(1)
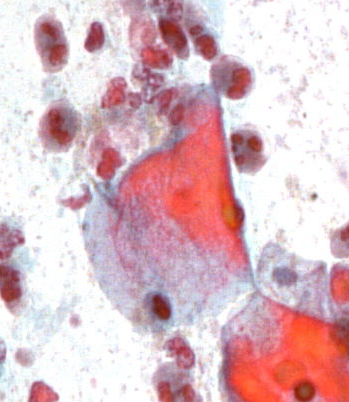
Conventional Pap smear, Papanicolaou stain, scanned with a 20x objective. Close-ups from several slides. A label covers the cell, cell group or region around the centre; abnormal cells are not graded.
{"screening_result": "not interpretable"}
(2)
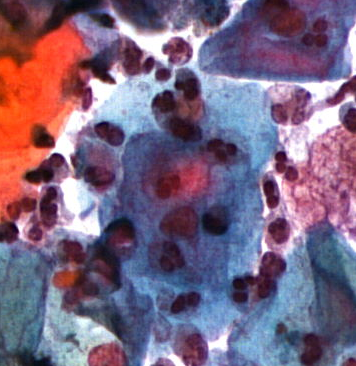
{"screening_result": "normal cells (NILM)"}
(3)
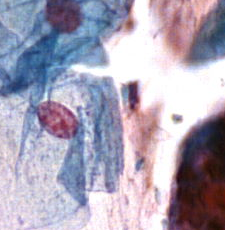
{"screening_result": "normal cells (NILM)"}